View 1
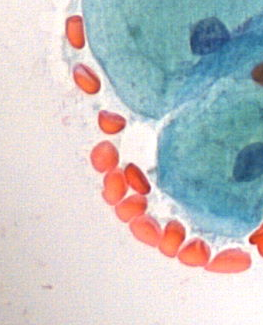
Digitized Pap smear, conventional preparation.
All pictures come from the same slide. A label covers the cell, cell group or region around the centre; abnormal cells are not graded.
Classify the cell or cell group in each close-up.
Seen here: normal cells (NILM).
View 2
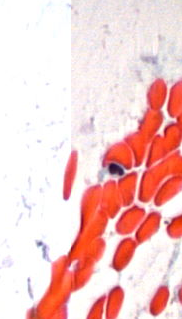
Read as not interpretable.
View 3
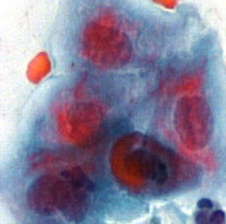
Classified as abnormal epithelial cells.
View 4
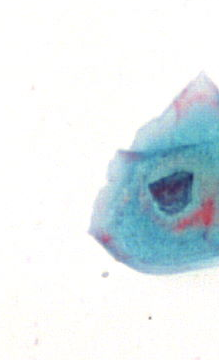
Classified as abnormal epithelial cells.
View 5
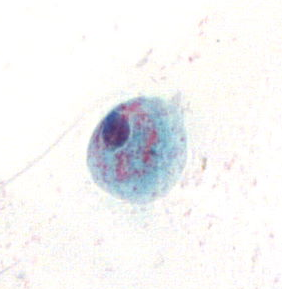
Seen here: normal cells (NILM).
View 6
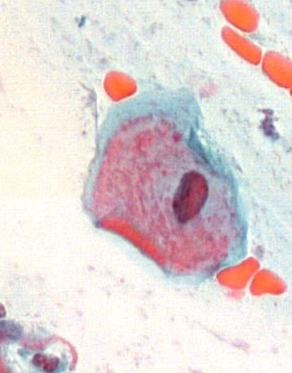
Interpretation: abnormal epithelial cells.